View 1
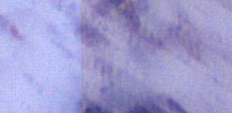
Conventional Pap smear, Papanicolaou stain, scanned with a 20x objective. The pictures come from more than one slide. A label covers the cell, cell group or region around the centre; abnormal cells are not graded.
Read as unsuitable for assessment.
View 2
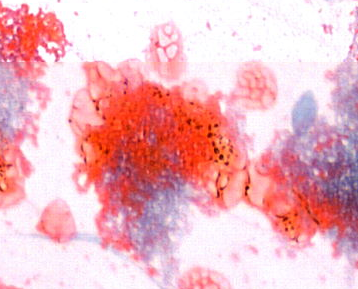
Seen here: unsuitable for assessment.
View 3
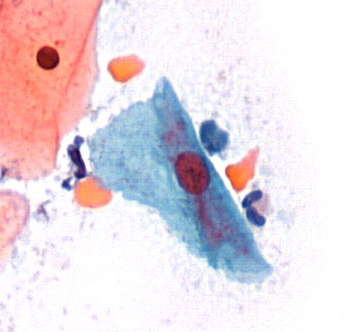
Classified as no epithelial abnormality (NILM).